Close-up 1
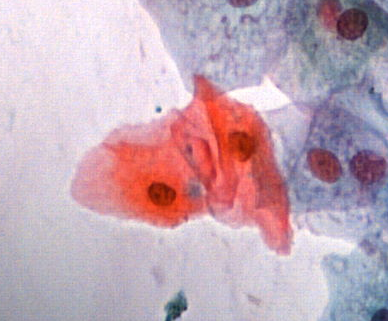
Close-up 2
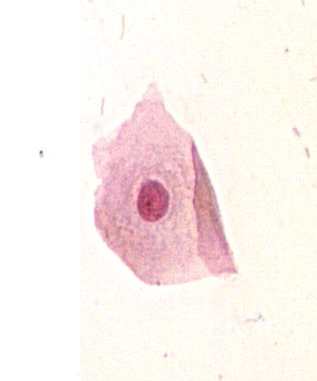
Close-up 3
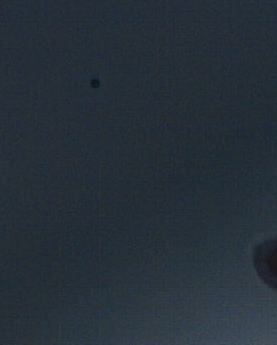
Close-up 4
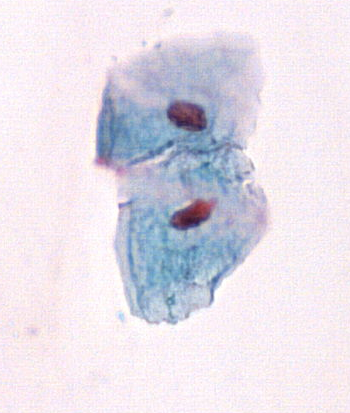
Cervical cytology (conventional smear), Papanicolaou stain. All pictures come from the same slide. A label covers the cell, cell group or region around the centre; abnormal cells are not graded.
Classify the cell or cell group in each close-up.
Close-up 1: normal cells (NILM)
Close-up 2: normal cells (NILM)
Close-up 3: not interpretable
Close-up 4: normal cells (NILM)